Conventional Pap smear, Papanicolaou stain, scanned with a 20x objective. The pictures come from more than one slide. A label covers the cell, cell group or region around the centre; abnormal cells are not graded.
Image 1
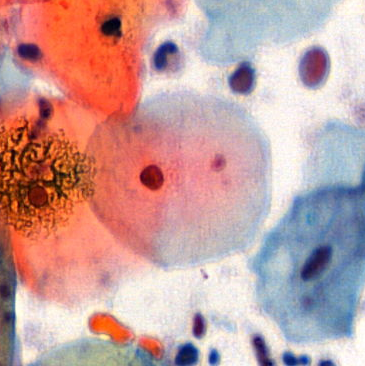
Seen here: normal cells (NILM).
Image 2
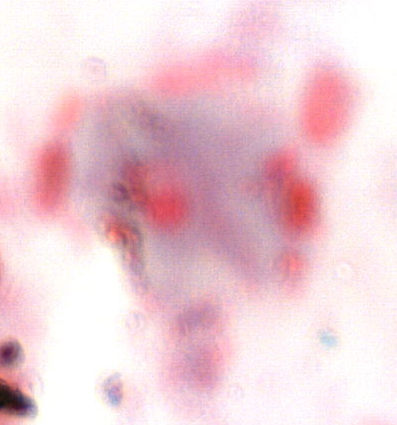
Seen here: not suitable for evaluation.